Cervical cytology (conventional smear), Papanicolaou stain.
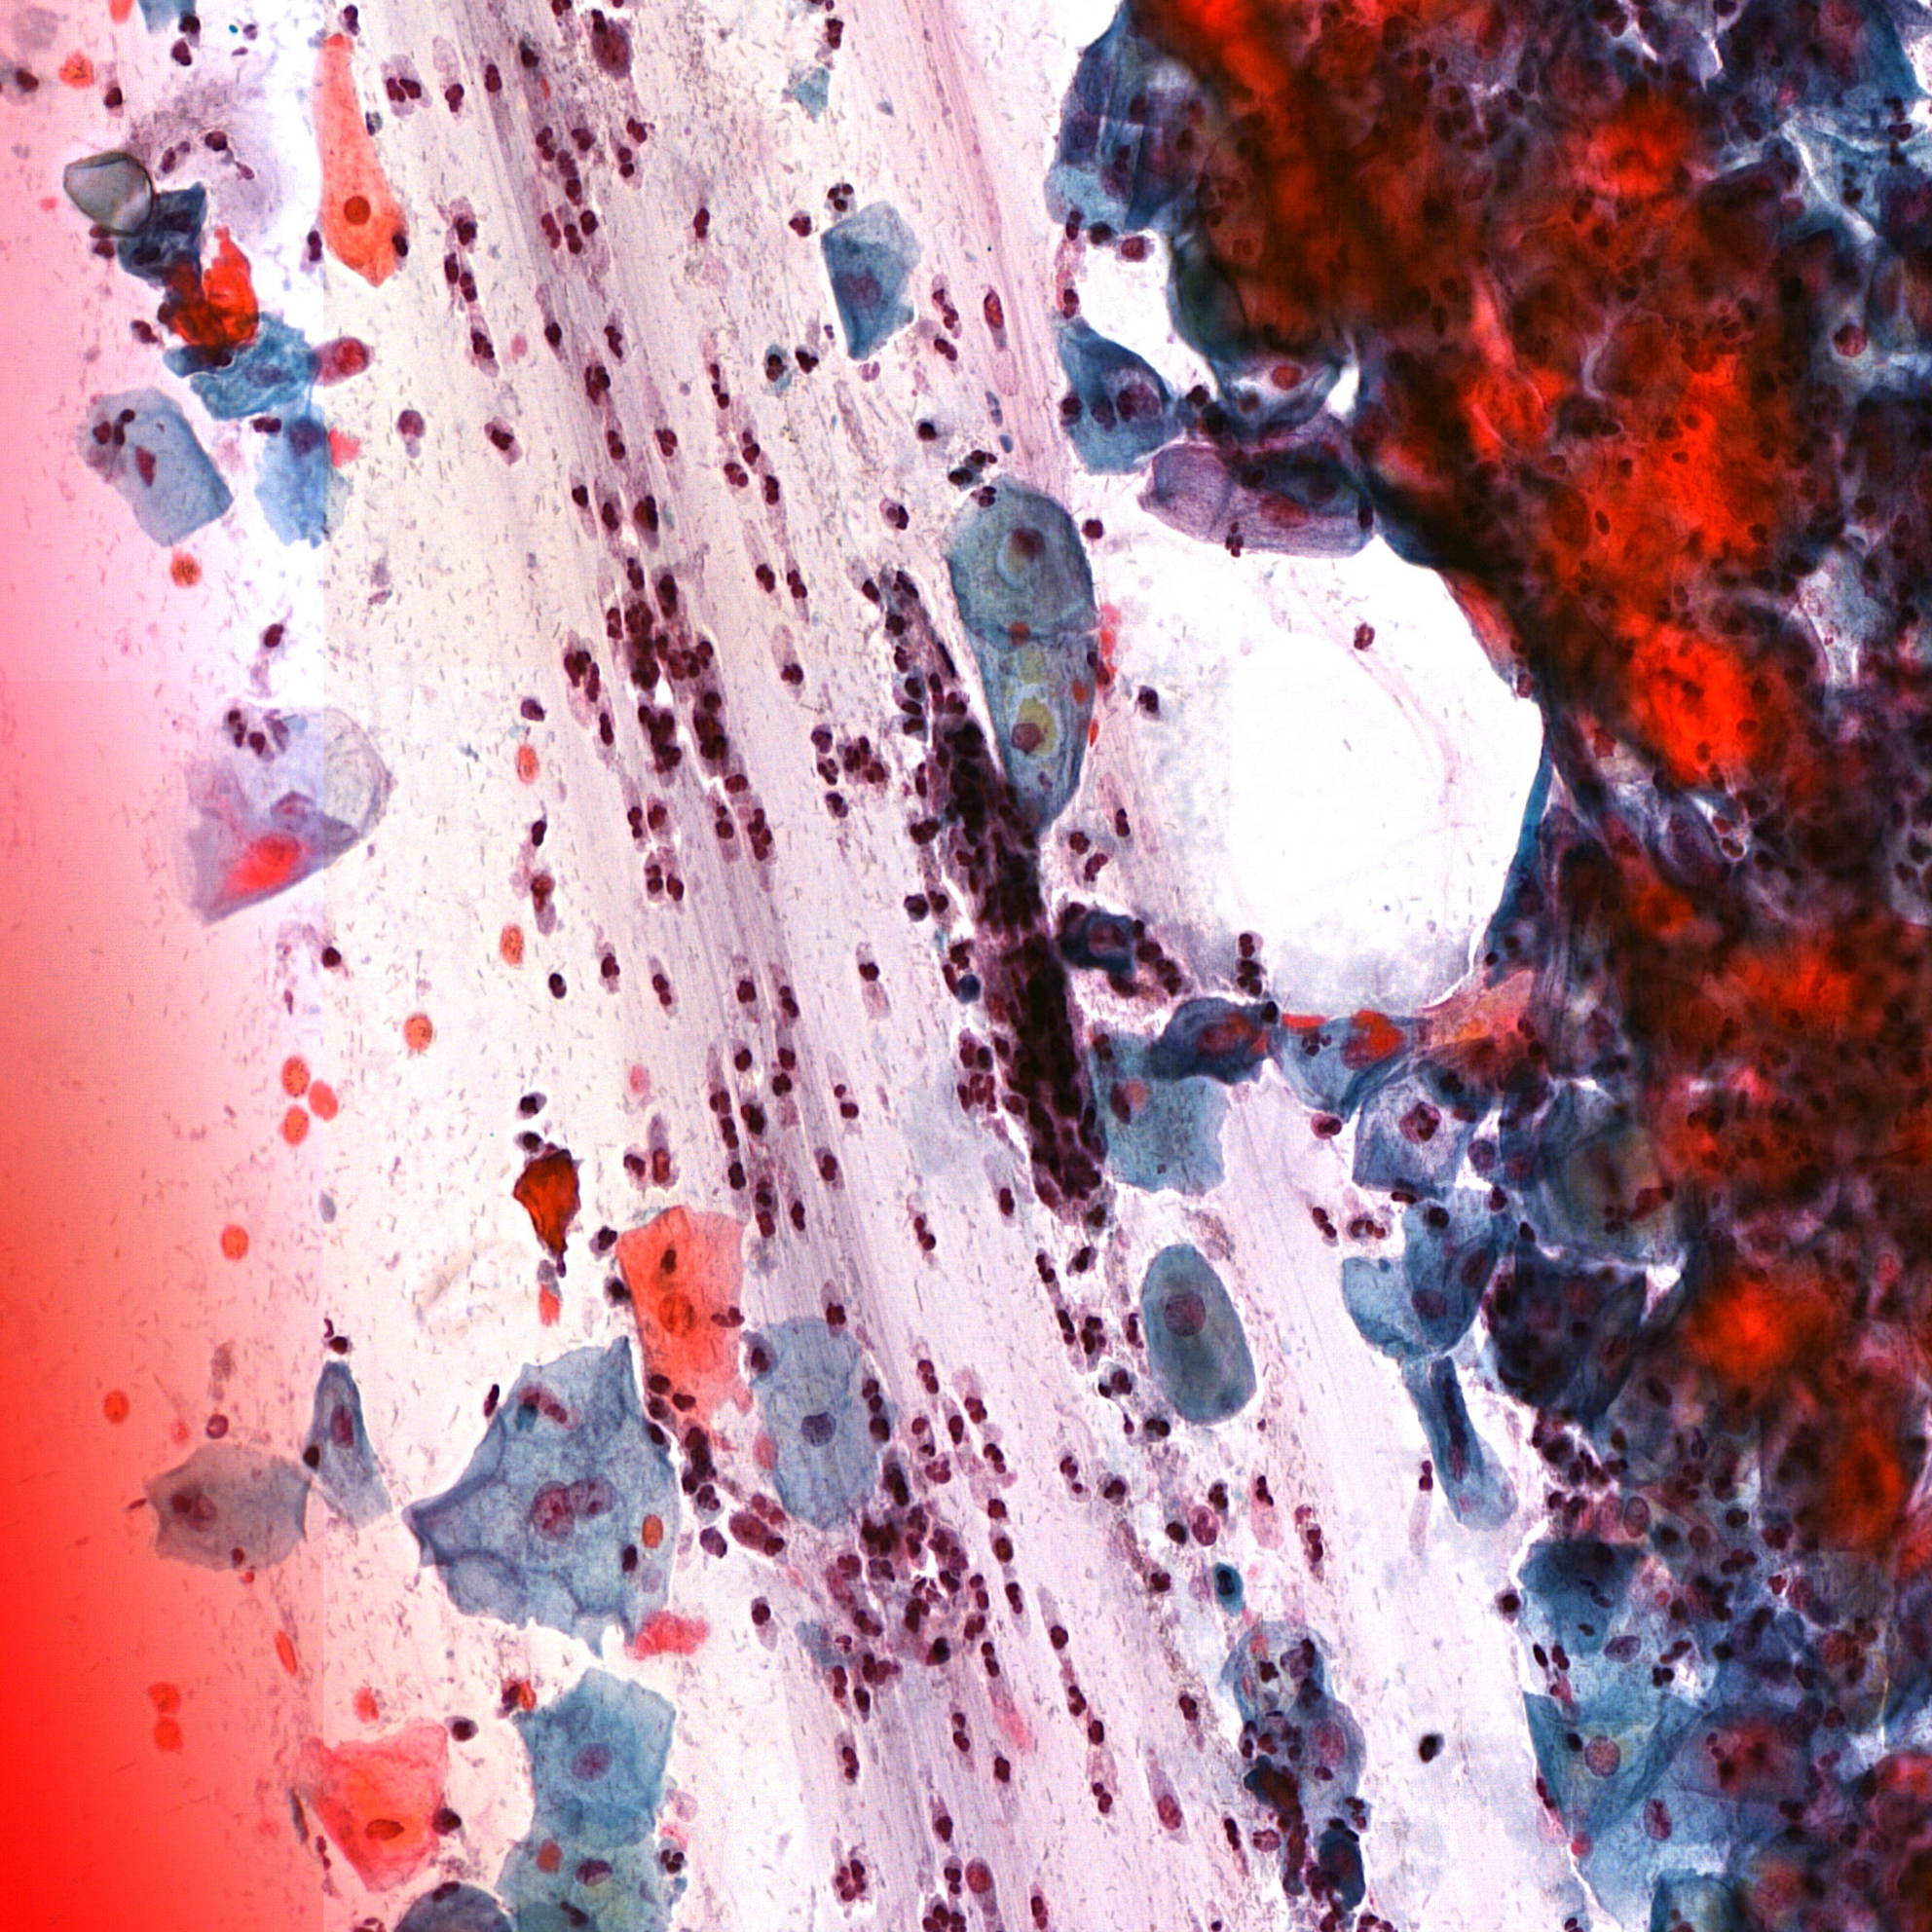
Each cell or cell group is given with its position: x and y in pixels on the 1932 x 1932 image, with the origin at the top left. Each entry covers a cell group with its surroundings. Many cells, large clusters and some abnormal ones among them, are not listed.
1. Normal cells (NILM): x=1146, y=149
2. Normal cells (NILM): x=872, y=281
3. Normal cells (NILM): x=270, y=375
4. Normal cells (NILM): x=149, y=460
5. Normal cells (NILM): x=289, y=498
6. Normal cells (NILM): x=1026, y=616
7. Normal cells (NILM): x=295, y=789
8. Normal cells (NILM): x=1151, y=1115
9. Normal cells (NILM): x=1406, y=1298
10. Normal cells (NILM): x=1196, y=1338
11. Normal cells (NILM): x=823, y=1415
12. Abnormal epithelial cells: x=548, y=1493
13. Normal cells (NILM): x=233, y=1502
14. Normal cells (NILM): x=589, y=1759
15. Normal cells (NILM): x=1616, y=1763